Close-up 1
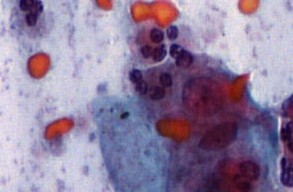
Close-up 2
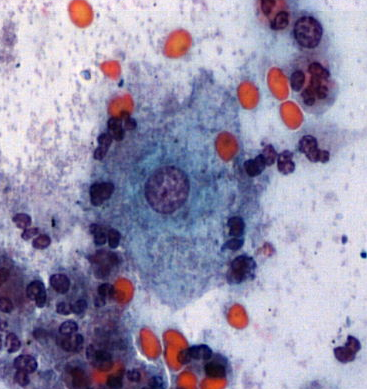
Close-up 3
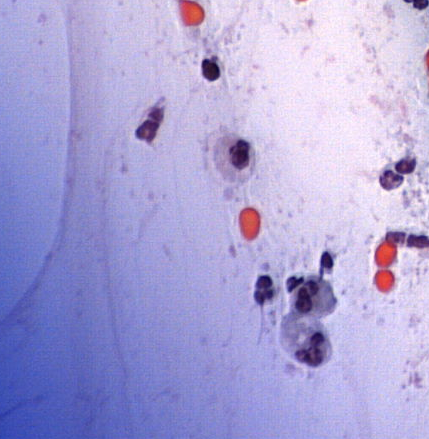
Digitized Pap smear, conventional preparation.
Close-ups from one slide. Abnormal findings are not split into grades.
Close-up 1: unsuitable for assessment
Close-up 2: no epithelial abnormality (NILM)
Close-up 3: unsuitable for assessment